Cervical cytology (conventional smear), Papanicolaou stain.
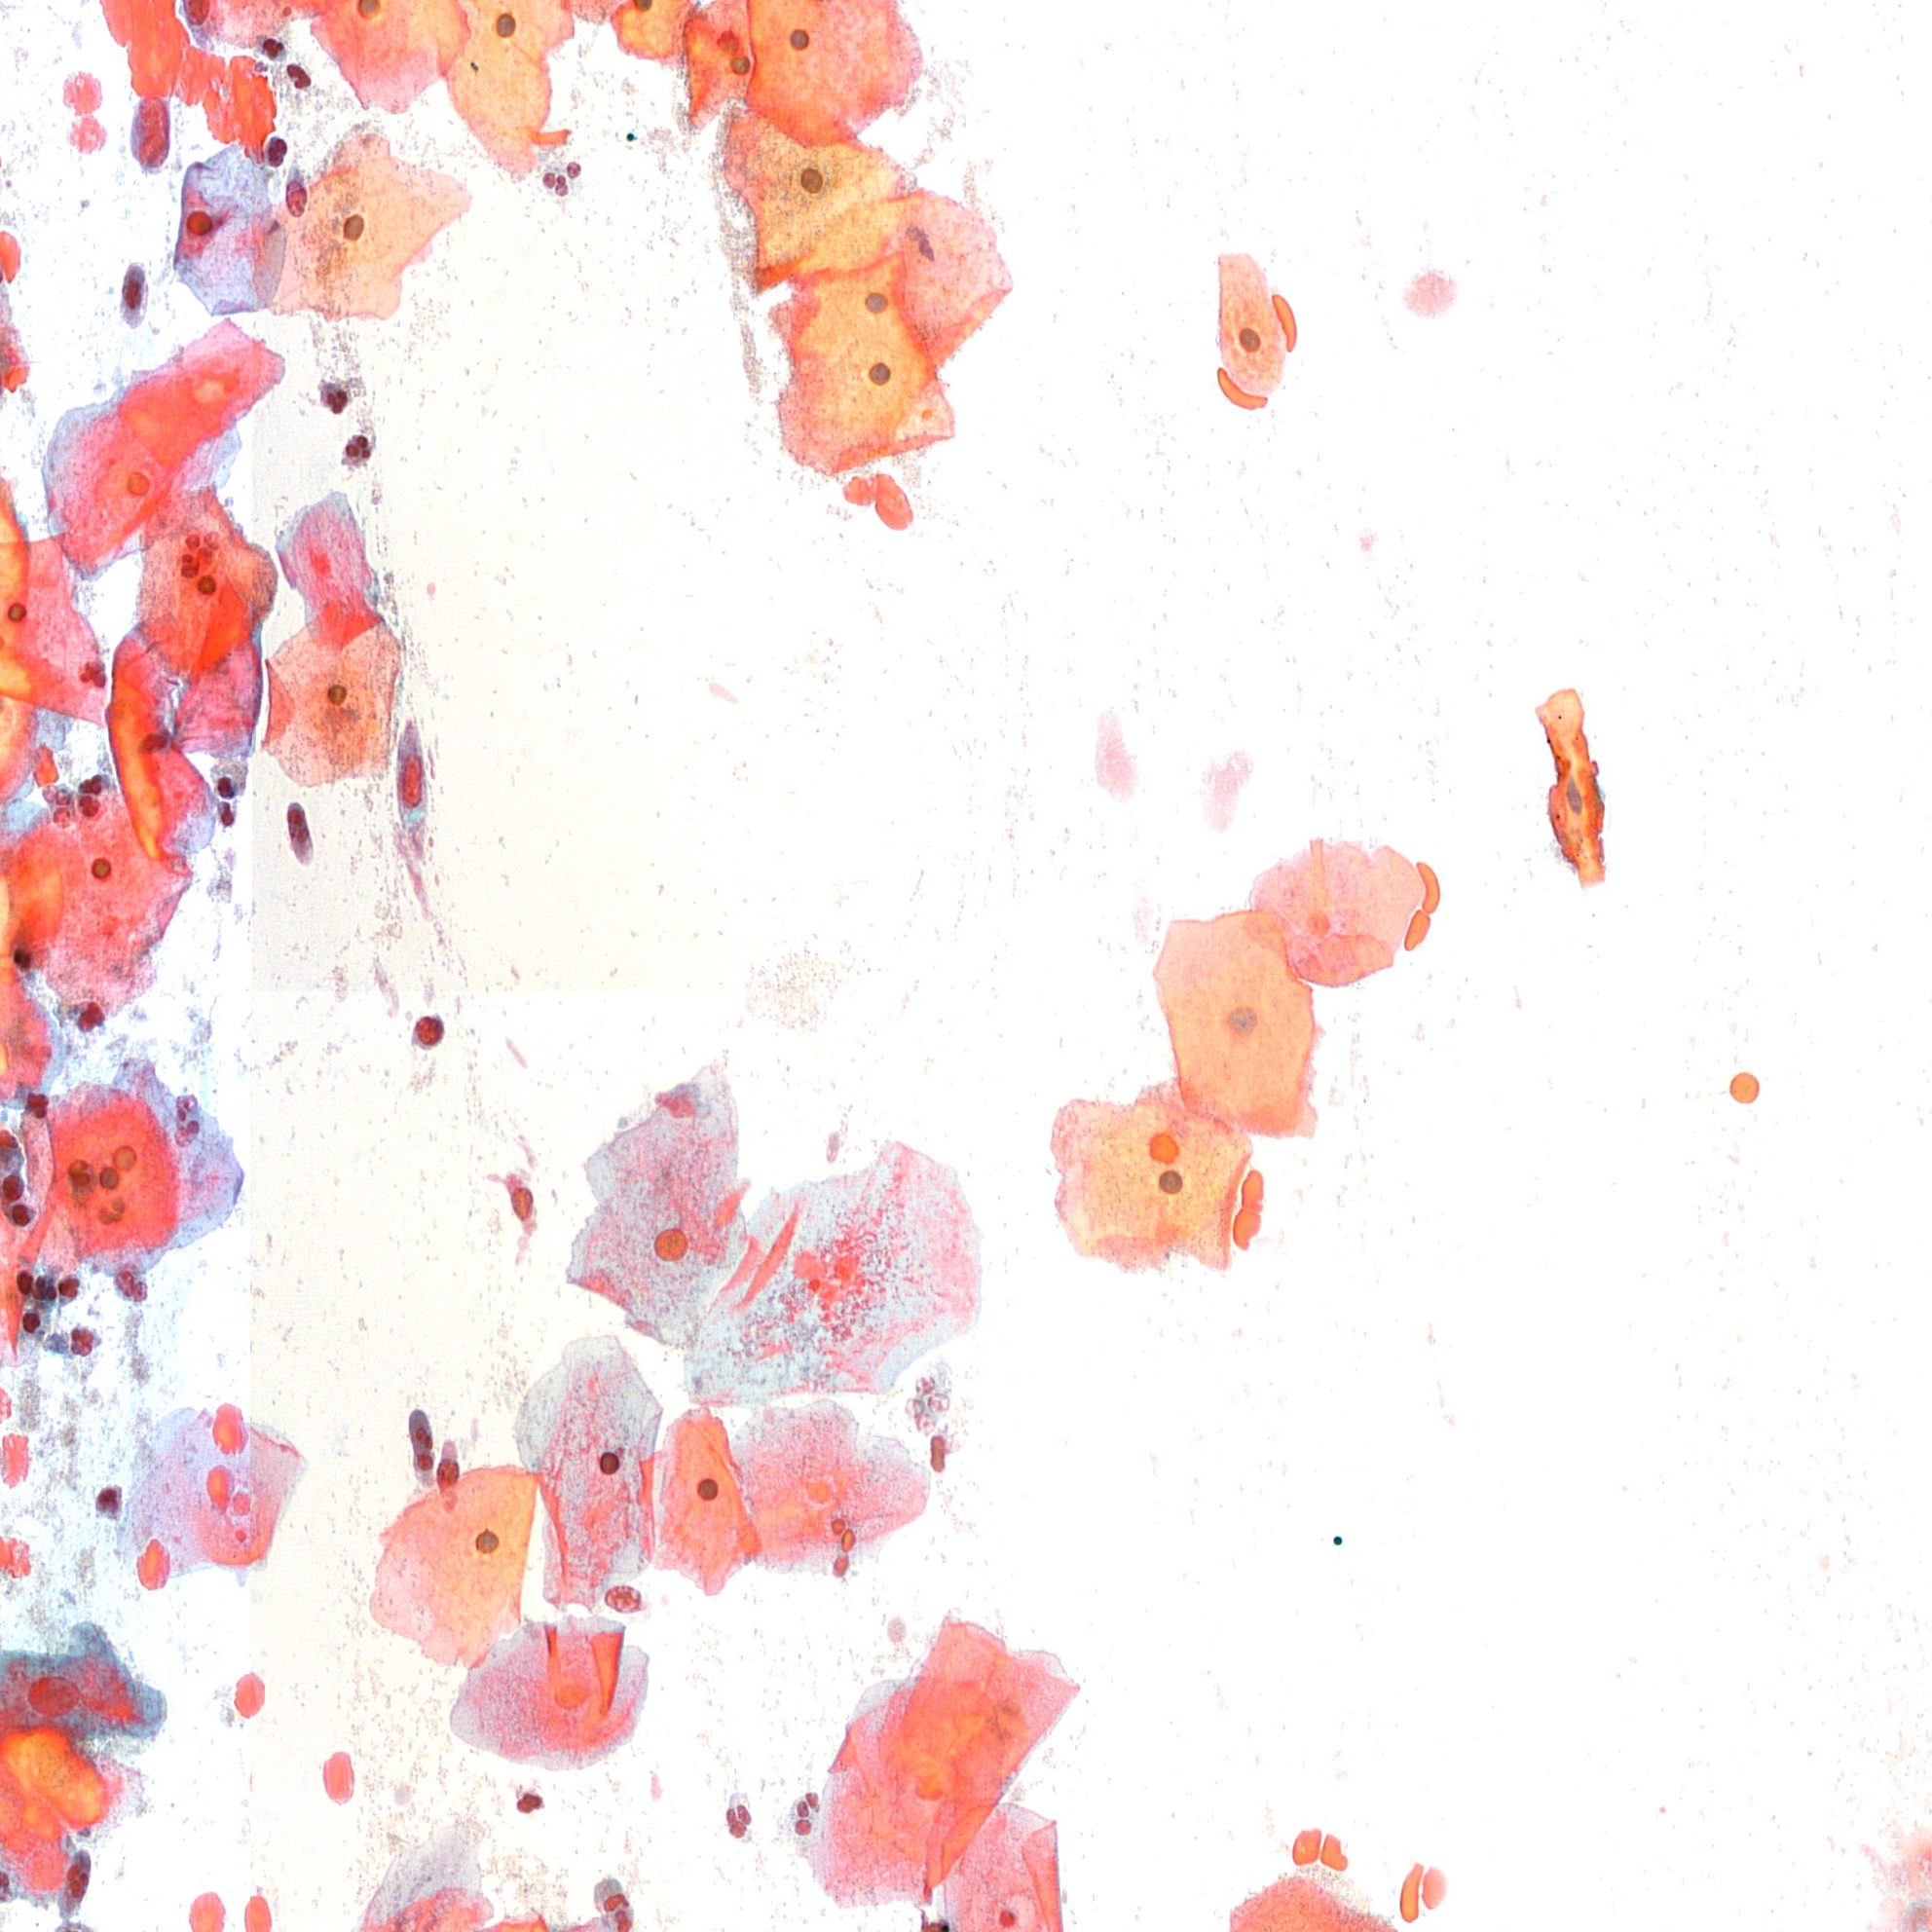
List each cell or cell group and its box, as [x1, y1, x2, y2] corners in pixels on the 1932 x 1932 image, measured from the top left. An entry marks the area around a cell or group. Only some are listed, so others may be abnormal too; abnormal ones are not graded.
Abnormal cells (epithelial cell abnormality): [0, 1584, 212, 1931]
No epithelial abnormality (NILM): [732, 1531, 1161, 1932]